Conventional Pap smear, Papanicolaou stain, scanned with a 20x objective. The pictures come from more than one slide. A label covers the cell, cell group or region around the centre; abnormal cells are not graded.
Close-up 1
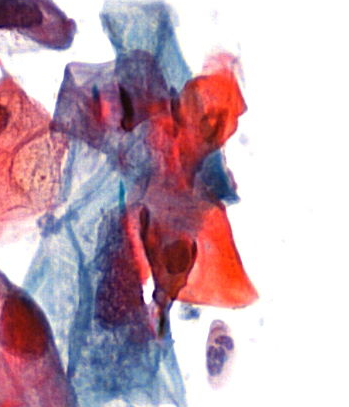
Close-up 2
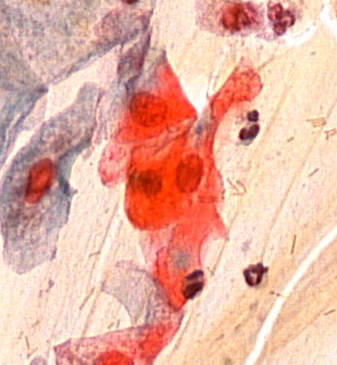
Close-up 1: abnormal epithelial cells
Close-up 2: abnormal epithelial cells